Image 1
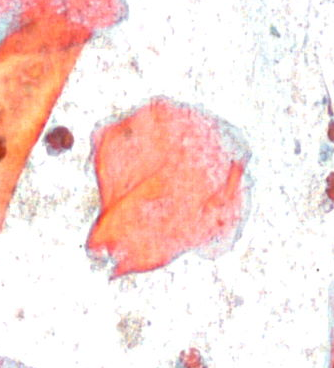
Conventional Pap smear, Papanicolaou stain, scanned with a 20x objective.
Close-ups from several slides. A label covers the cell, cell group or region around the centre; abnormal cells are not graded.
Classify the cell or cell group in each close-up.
Classified as unsuitable for assessment.
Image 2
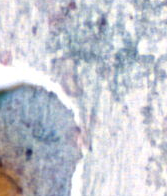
Classified as unsuitable for assessment.
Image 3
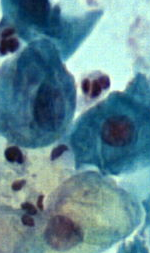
Classified as no epithelial abnormality (NILM).
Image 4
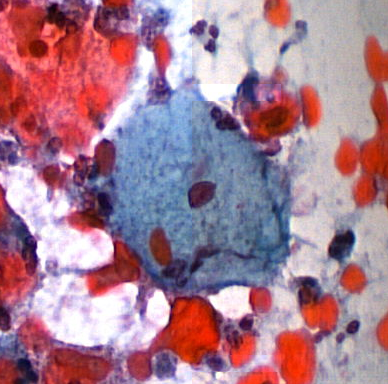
No epithelial abnormality (NILM).
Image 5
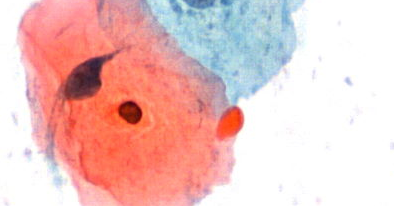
Read as no epithelial abnormality (NILM).